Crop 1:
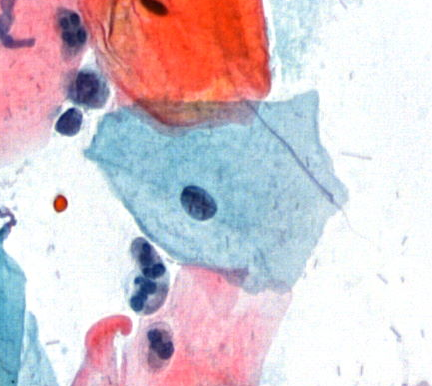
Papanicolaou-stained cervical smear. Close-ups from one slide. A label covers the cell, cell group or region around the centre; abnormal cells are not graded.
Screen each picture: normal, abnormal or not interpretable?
Read as normal cells (NILM).
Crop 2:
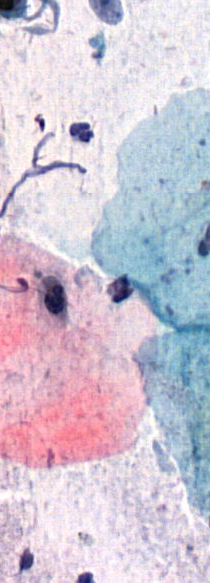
Normal cells (NILM).
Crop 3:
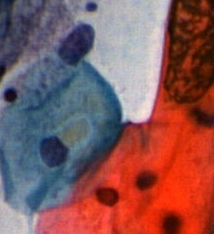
Seen here: normal cells (NILM).
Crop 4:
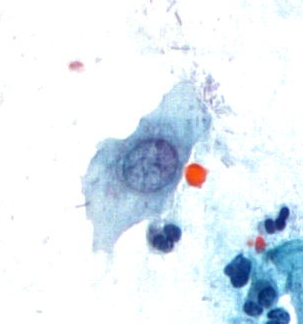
Seen here: epithelial cell abnormality.
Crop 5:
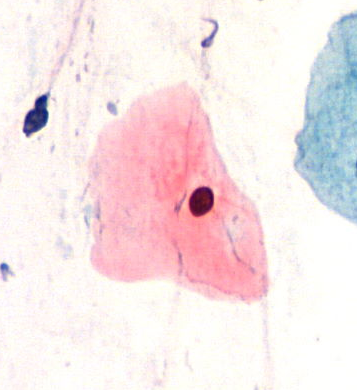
Read as normal cells (NILM).